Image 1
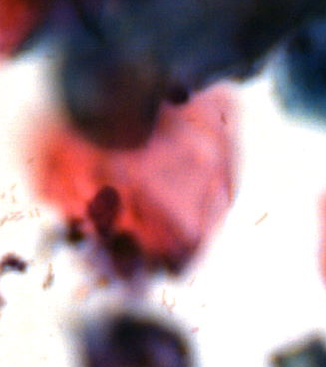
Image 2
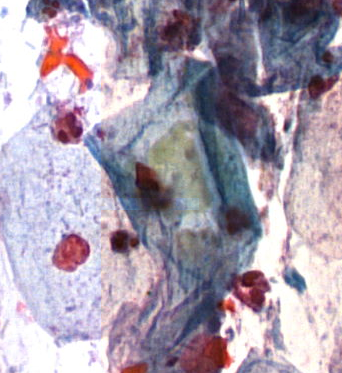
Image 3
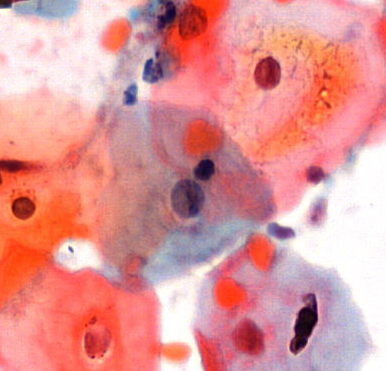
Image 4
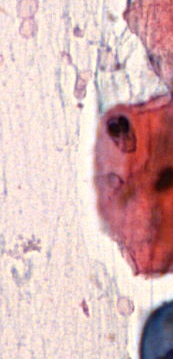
Digitized Pap smear, conventional preparation.
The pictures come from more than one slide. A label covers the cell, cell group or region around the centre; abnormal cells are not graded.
Image 1: not interpretable
Image 2: abnormal cells (epithelial cell abnormality)
Image 3: negative for intraepithelial lesion or malignancy (NILM)
Image 4: not interpretable